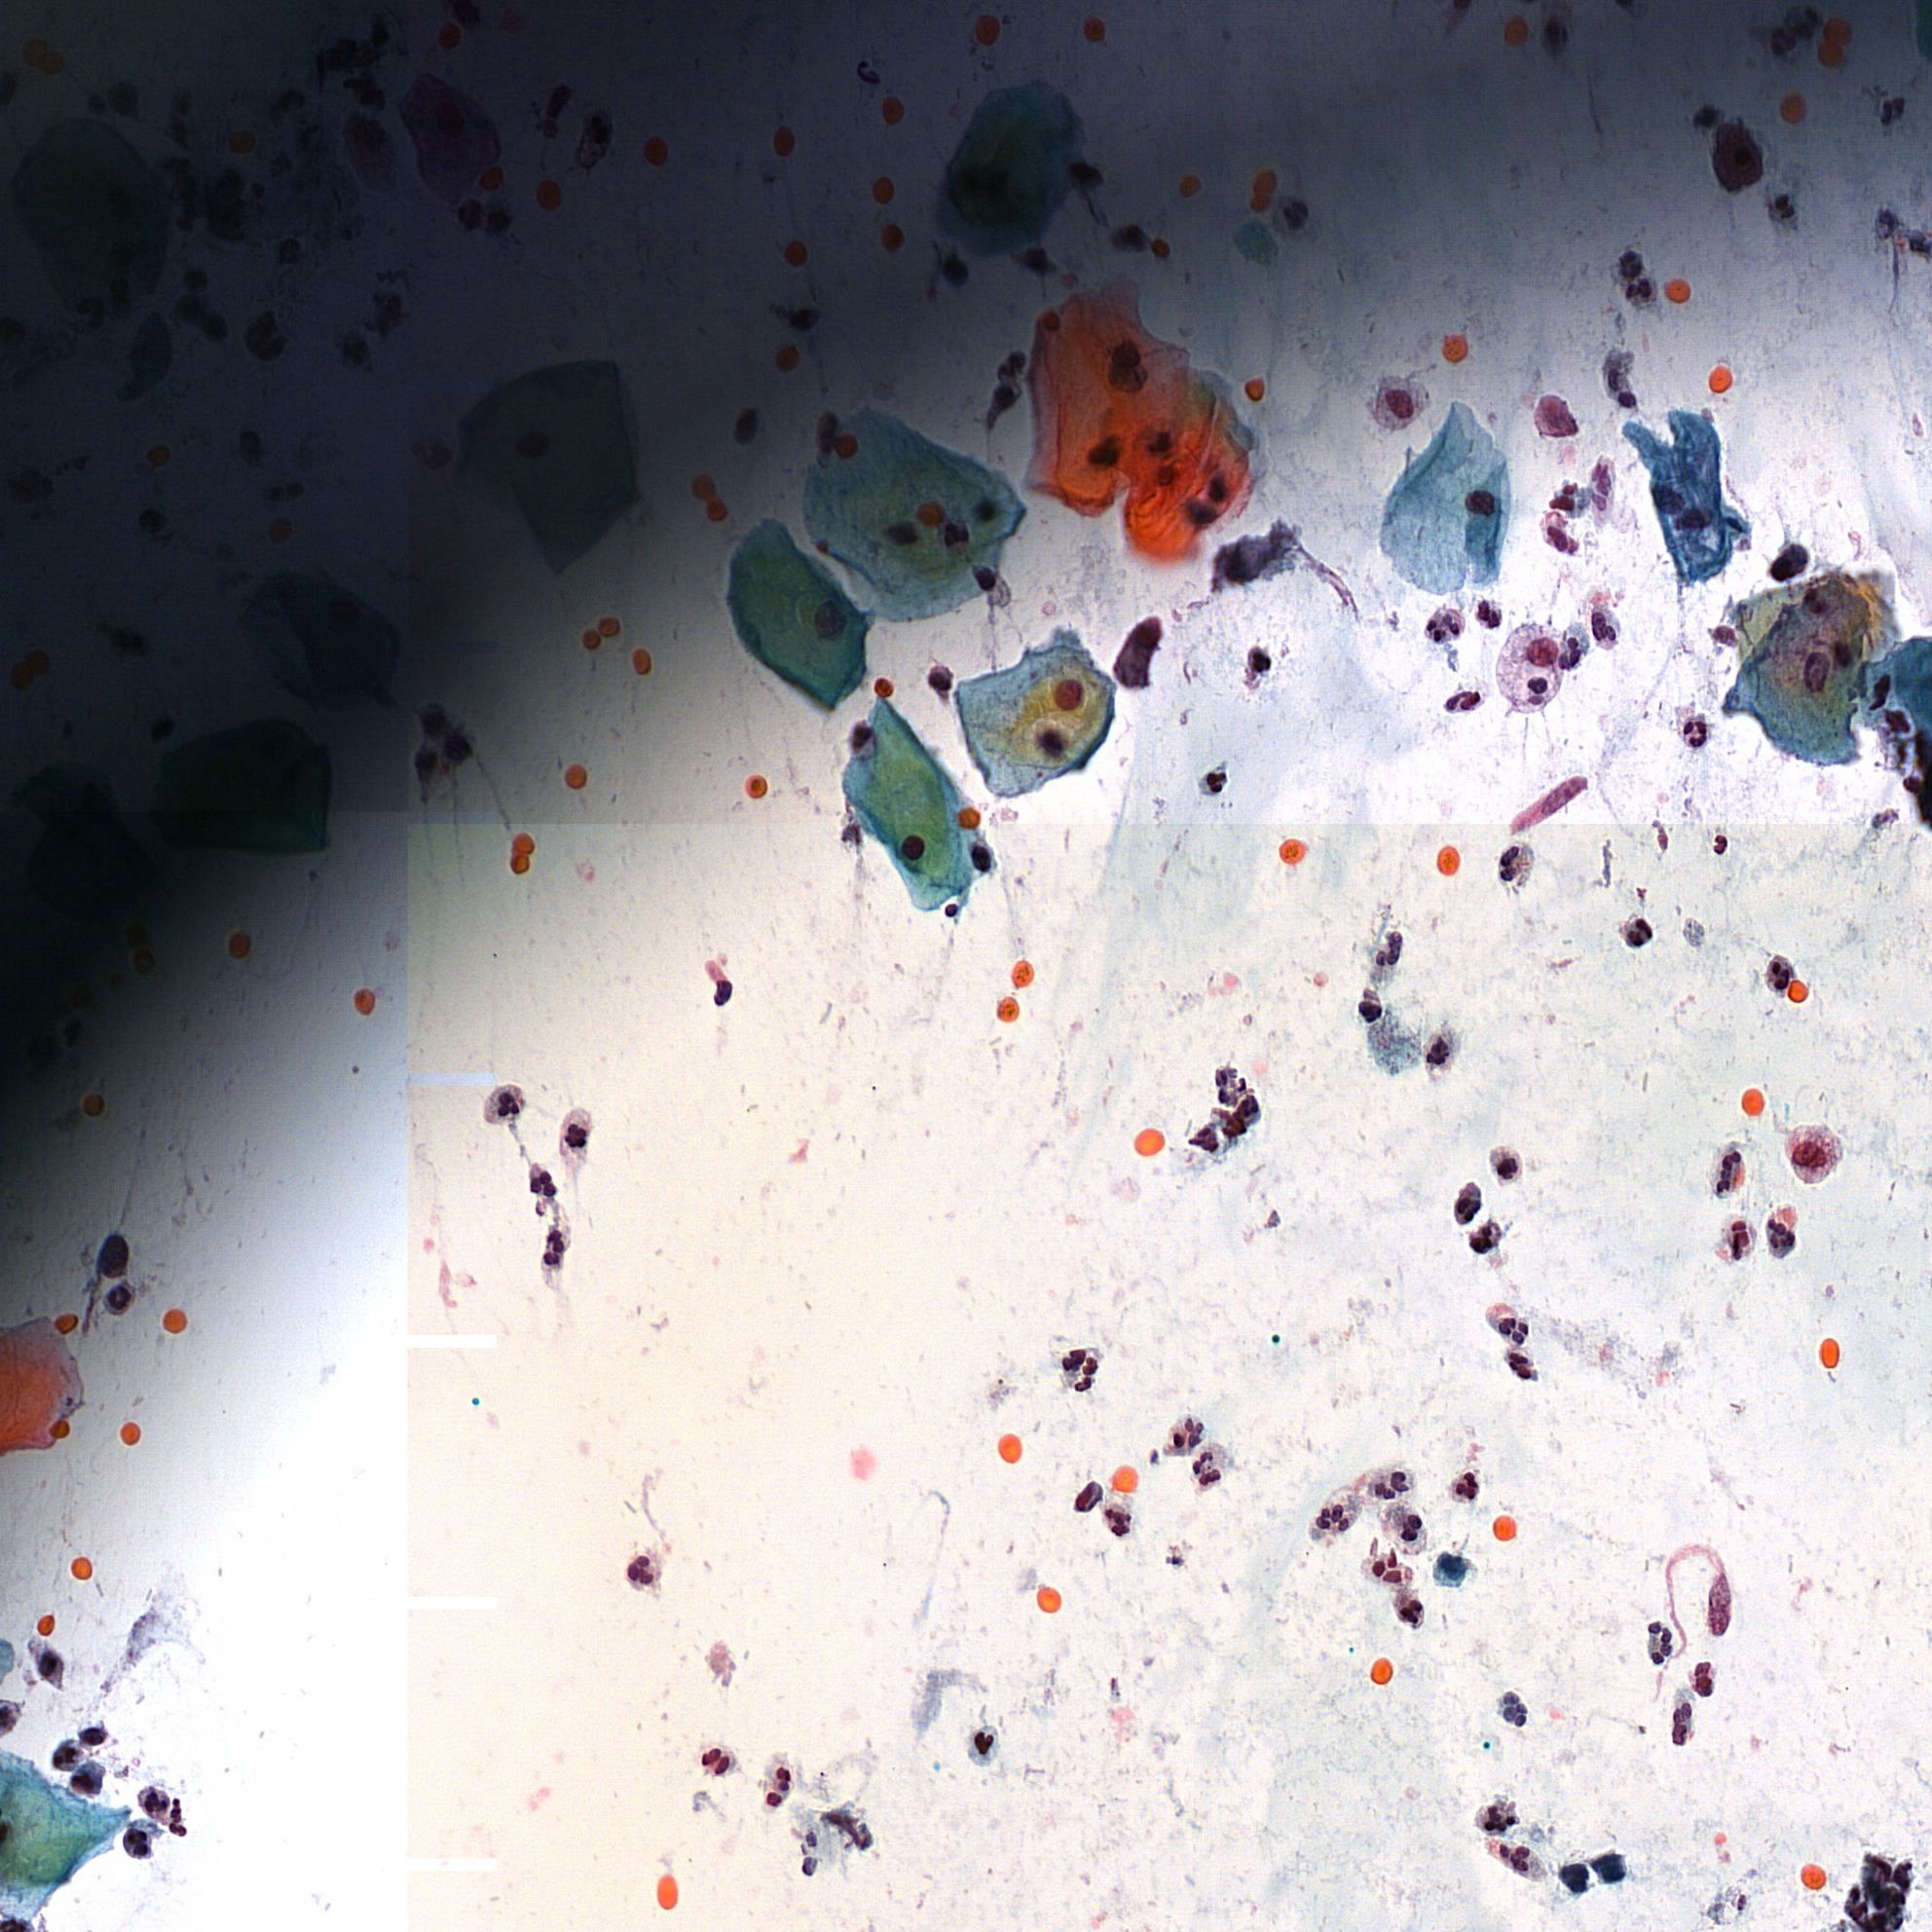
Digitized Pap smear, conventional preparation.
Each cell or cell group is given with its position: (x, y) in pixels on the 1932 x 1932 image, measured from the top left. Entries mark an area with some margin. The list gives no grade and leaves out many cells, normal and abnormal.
Normal cells (NILM): (1806, 672); (1032, 726); (919, 816)